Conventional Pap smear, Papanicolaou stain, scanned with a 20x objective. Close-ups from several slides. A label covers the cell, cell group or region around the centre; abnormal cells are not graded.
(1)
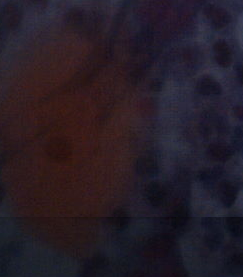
{"screening_result": "not interpretable"}
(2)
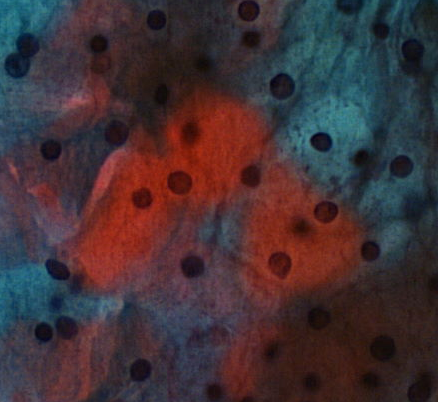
{"screening_result": "normal cells (NILM)"}
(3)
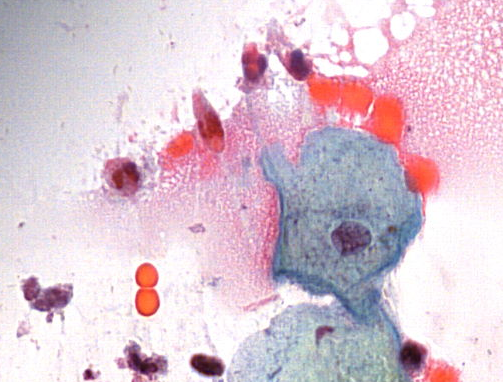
{"screening_result": "normal cells (NILM)"}